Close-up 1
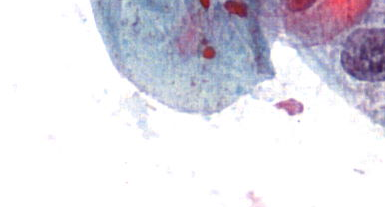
Digitized Pap smear, conventional preparation.
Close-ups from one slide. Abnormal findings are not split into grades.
Screening result: abnormal cells (epithelial cell abnormality)
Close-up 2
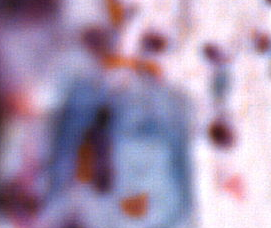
Screening result: unsuitable for assessment
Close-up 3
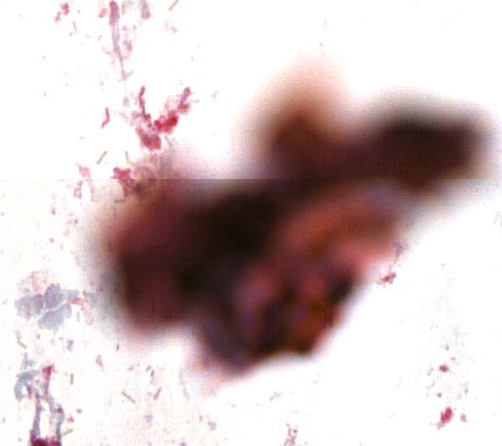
Screening result: unsuitable for assessment
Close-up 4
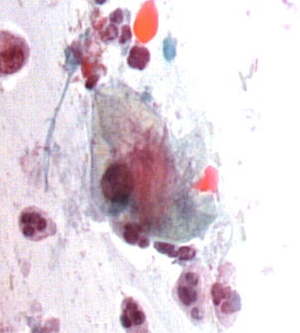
Screening result: negative for intraepithelial lesion or malignancy (NILM)
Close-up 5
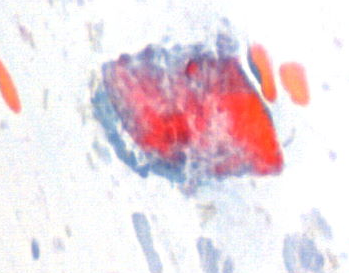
Screening result: unsuitable for assessment
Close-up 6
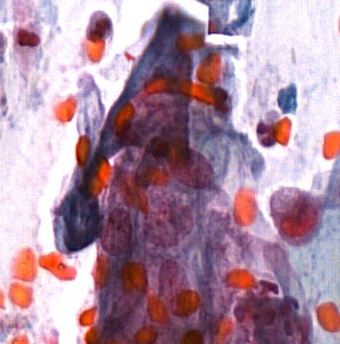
Screening result: unsuitable for assessment